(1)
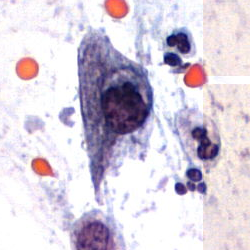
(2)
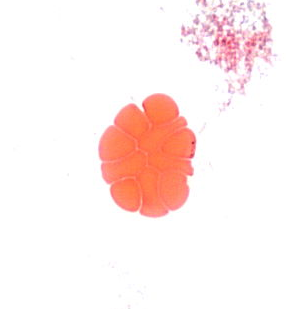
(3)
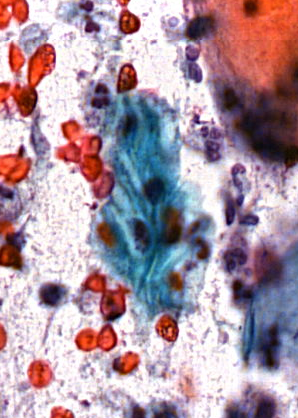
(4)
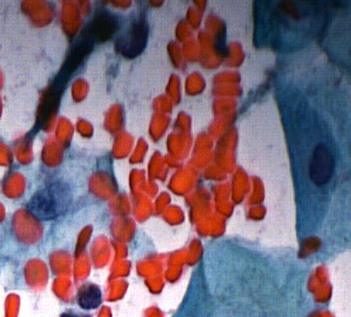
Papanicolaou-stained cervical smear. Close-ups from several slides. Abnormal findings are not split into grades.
Image 1: abnormal cells (epithelial cell abnormality)
Image 2: not interpretable
Image 3: normal cells (NILM)
Image 4: normal cells (NILM)